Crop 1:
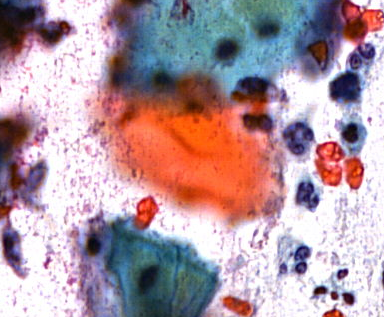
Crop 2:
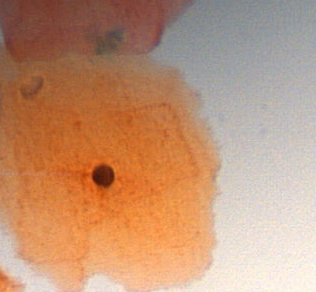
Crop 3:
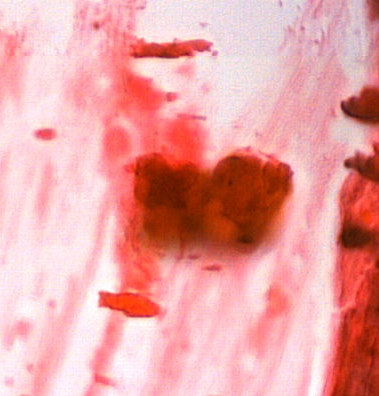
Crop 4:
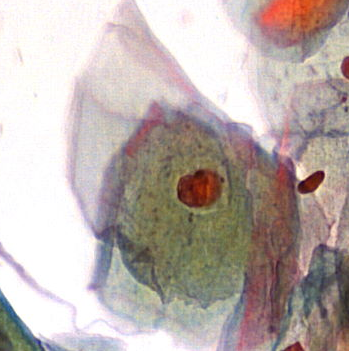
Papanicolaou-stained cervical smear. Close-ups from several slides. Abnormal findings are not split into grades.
Crop 1: unsuitable for assessment
Crop 2: negative for intraepithelial lesion or malignancy (NILM)
Crop 3: unsuitable for assessment
Crop 4: epithelial cell abnormality